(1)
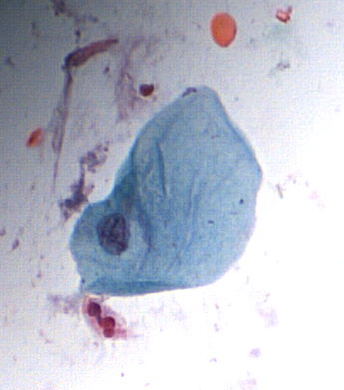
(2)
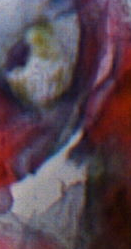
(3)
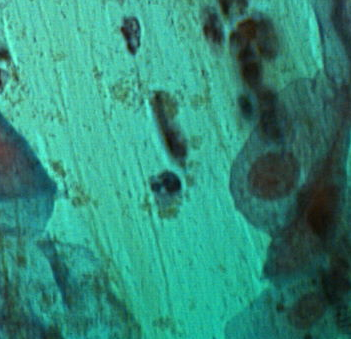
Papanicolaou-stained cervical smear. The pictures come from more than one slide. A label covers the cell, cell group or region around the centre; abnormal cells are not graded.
Image 1: normal cells (NILM)
Image 2: not interpretable
Image 3: abnormal cells (epithelial cell abnormality)